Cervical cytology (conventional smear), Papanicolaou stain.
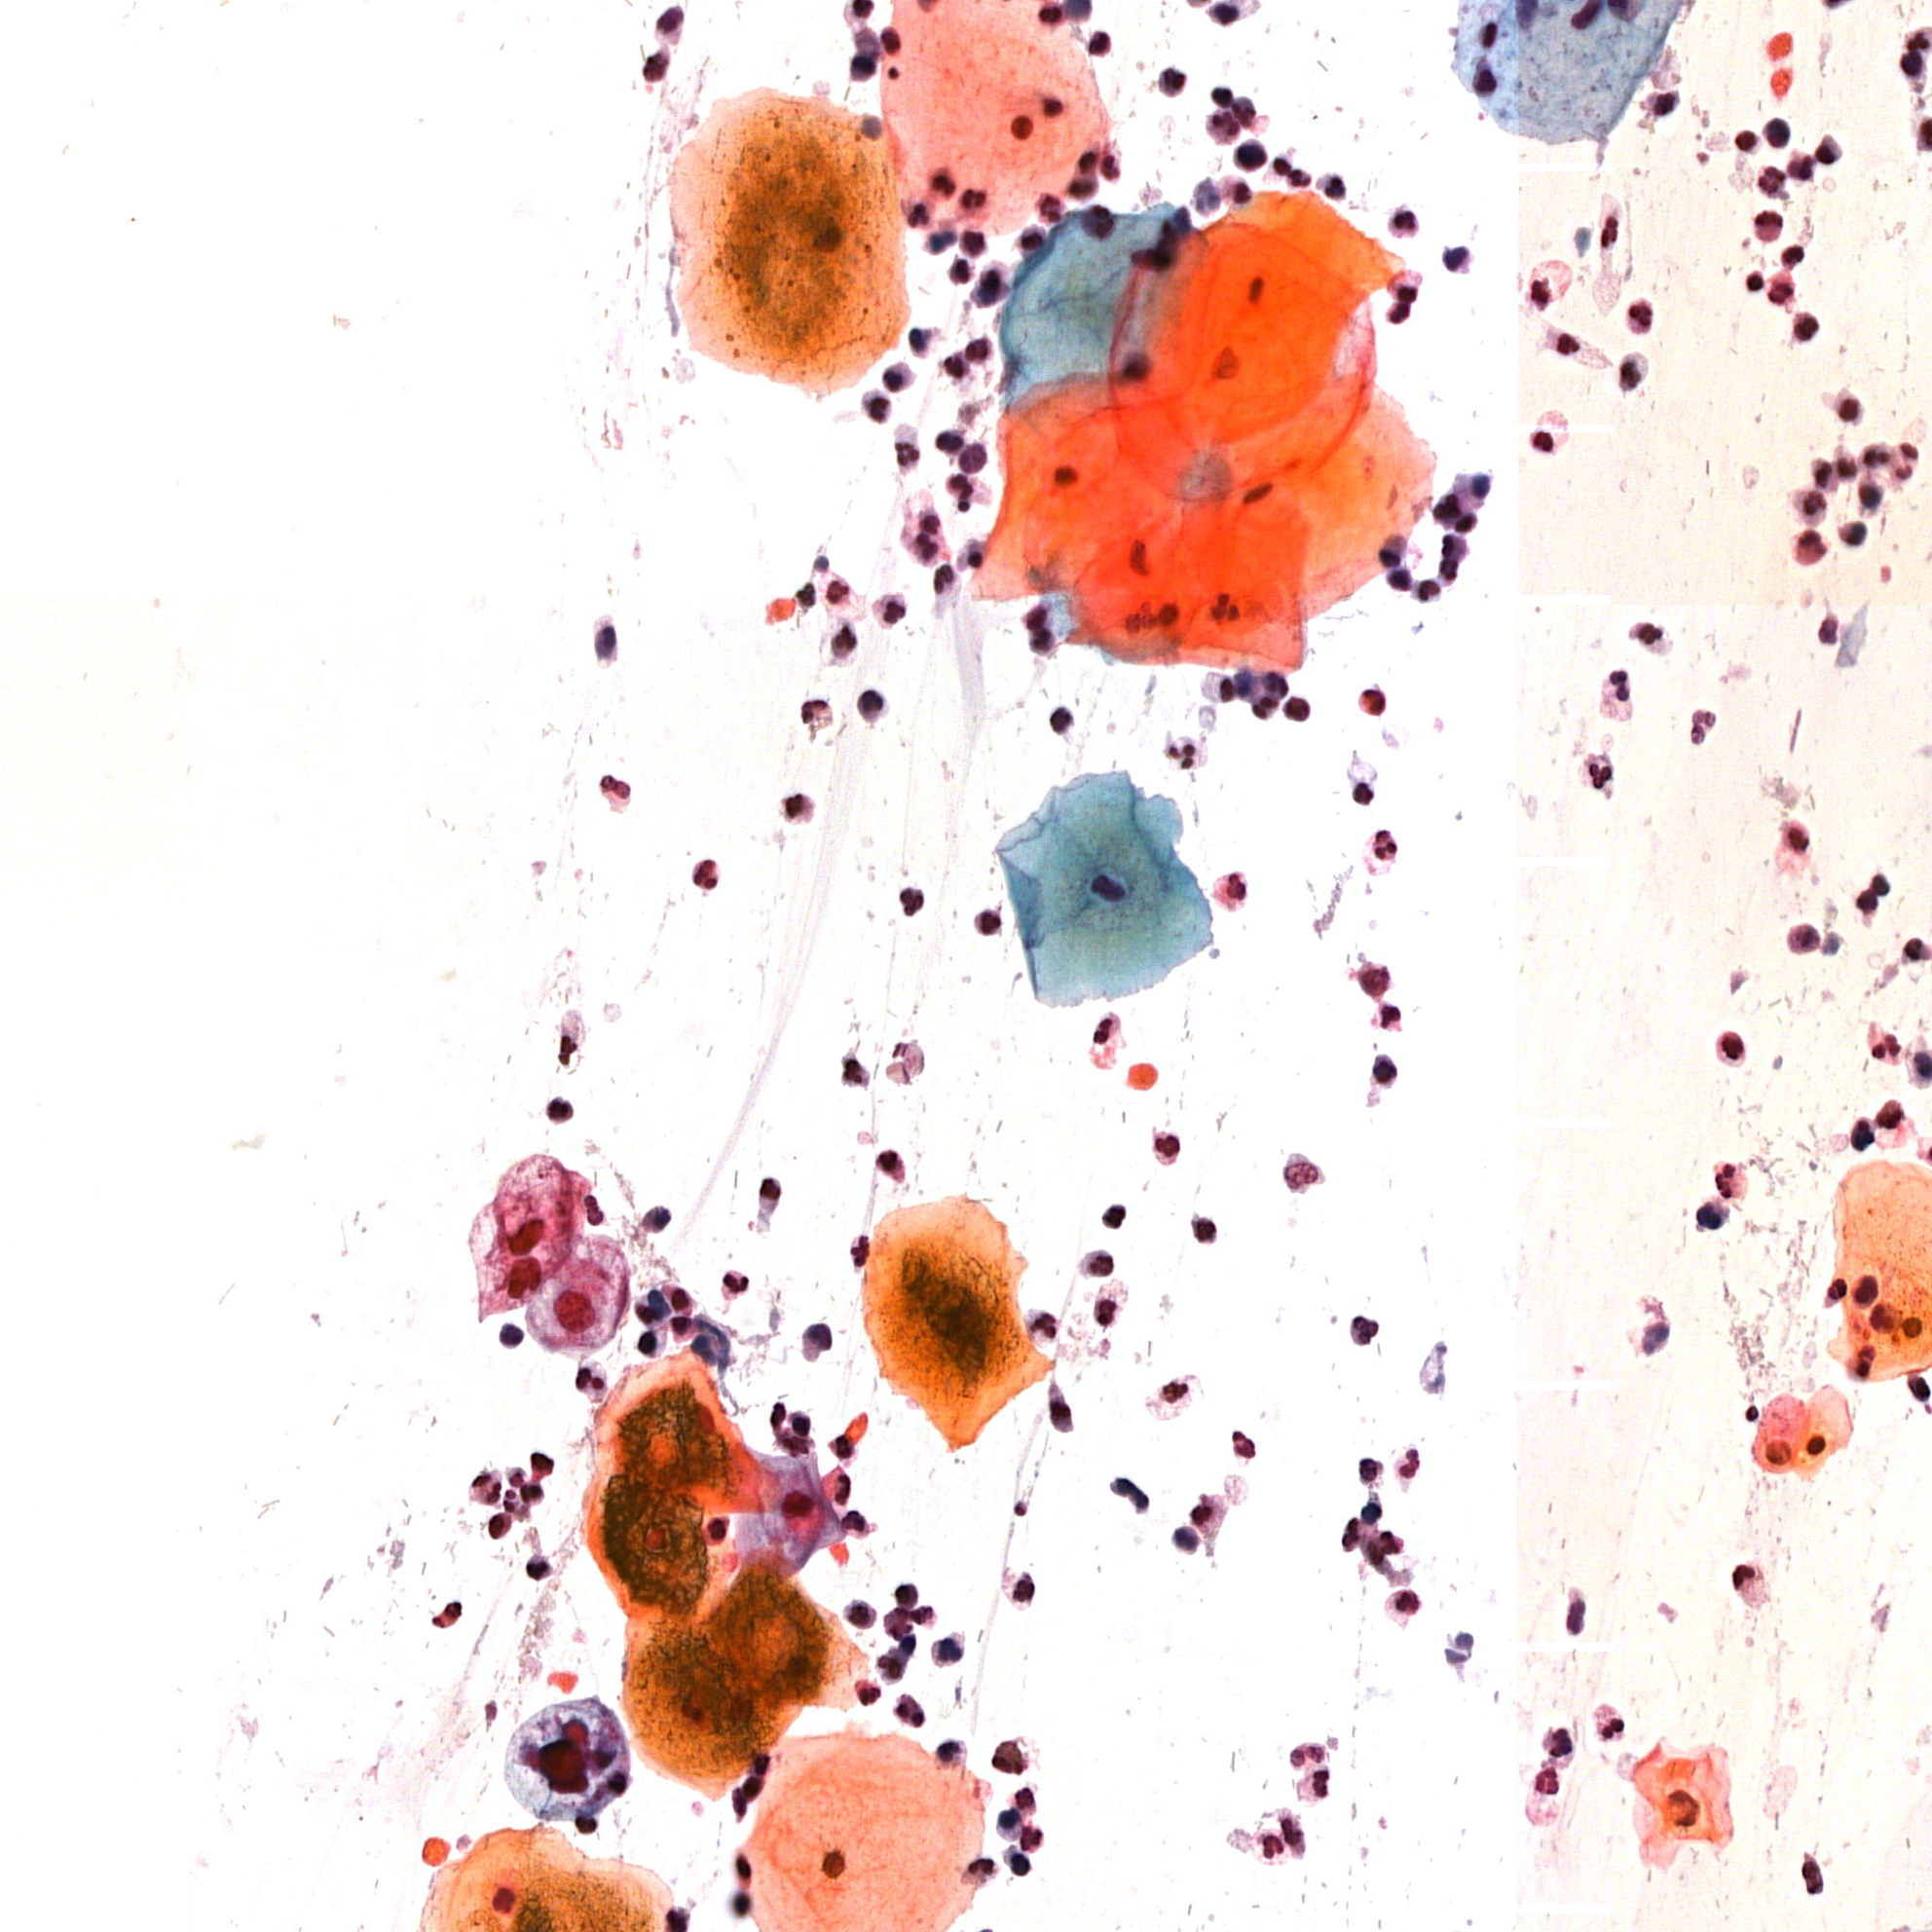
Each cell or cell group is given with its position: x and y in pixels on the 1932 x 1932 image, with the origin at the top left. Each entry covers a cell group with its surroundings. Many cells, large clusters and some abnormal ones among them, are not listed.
Epithelial cell abnormality: x=558, y=1256; x=1684, y=1812
Normal cells (NILM): x=1552, y=67; x=797, y=248; x=1104, y=887; x=1887, y=1274